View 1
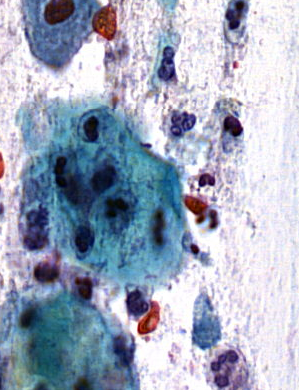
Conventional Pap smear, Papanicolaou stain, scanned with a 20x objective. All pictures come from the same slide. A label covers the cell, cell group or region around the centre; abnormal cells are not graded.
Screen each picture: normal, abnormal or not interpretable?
Seen here: not suitable for evaluation.
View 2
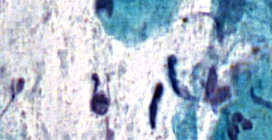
Classified as not suitable for evaluation.
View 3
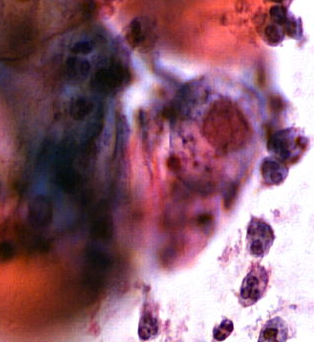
Seen here: not suitable for evaluation.
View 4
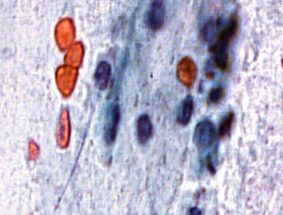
Seen here: not suitable for evaluation.
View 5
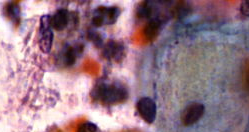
Not suitable for evaluation.
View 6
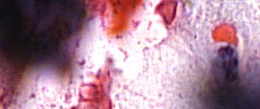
Classified as not suitable for evaluation.